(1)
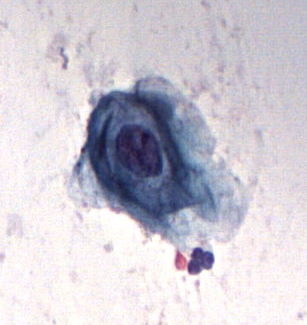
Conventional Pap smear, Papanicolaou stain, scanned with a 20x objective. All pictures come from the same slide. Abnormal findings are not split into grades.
Read as abnormal epithelial cells.
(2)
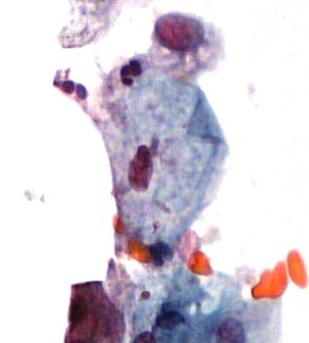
No epithelial abnormality (NILM).
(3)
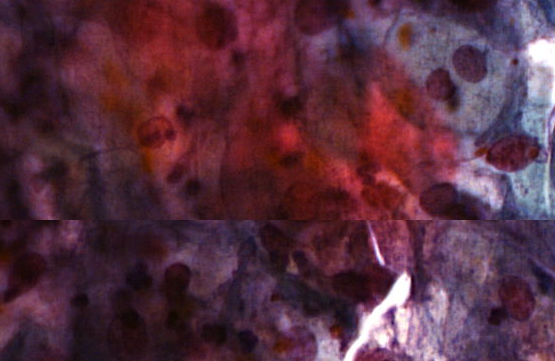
Seen here: no epithelial abnormality (NILM).
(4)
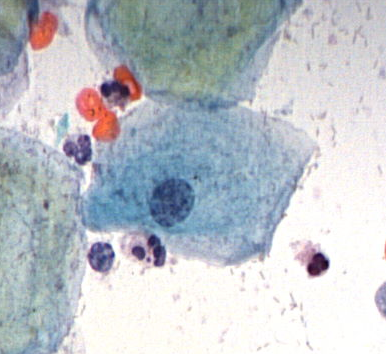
Seen here: no epithelial abnormality (NILM).
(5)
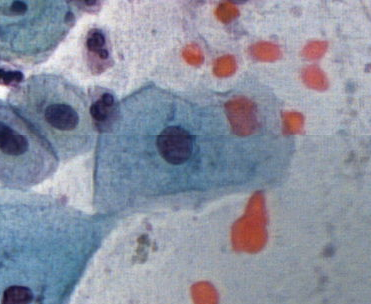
No epithelial abnormality (NILM).